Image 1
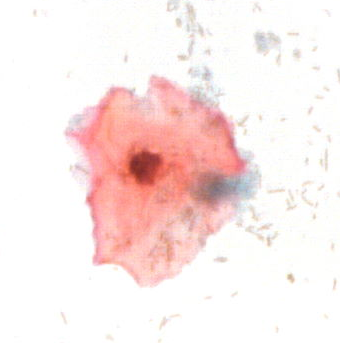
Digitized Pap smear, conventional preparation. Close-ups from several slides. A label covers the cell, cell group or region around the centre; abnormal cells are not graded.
Read as not suitable for evaluation.
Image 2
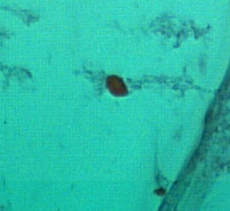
Read as not suitable for evaluation.
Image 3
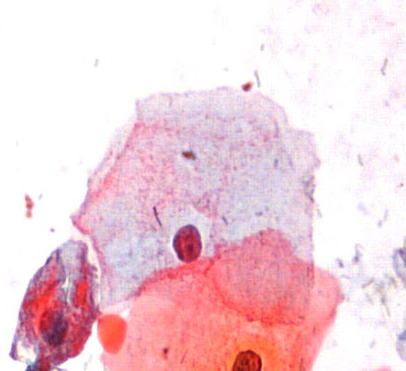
Interpretation: normal cells (NILM).
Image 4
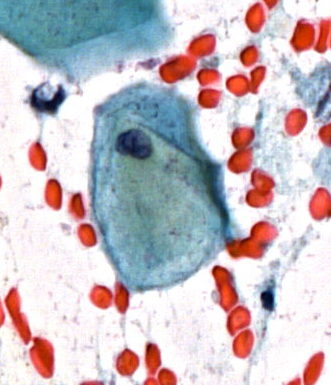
Classified as normal cells (NILM).